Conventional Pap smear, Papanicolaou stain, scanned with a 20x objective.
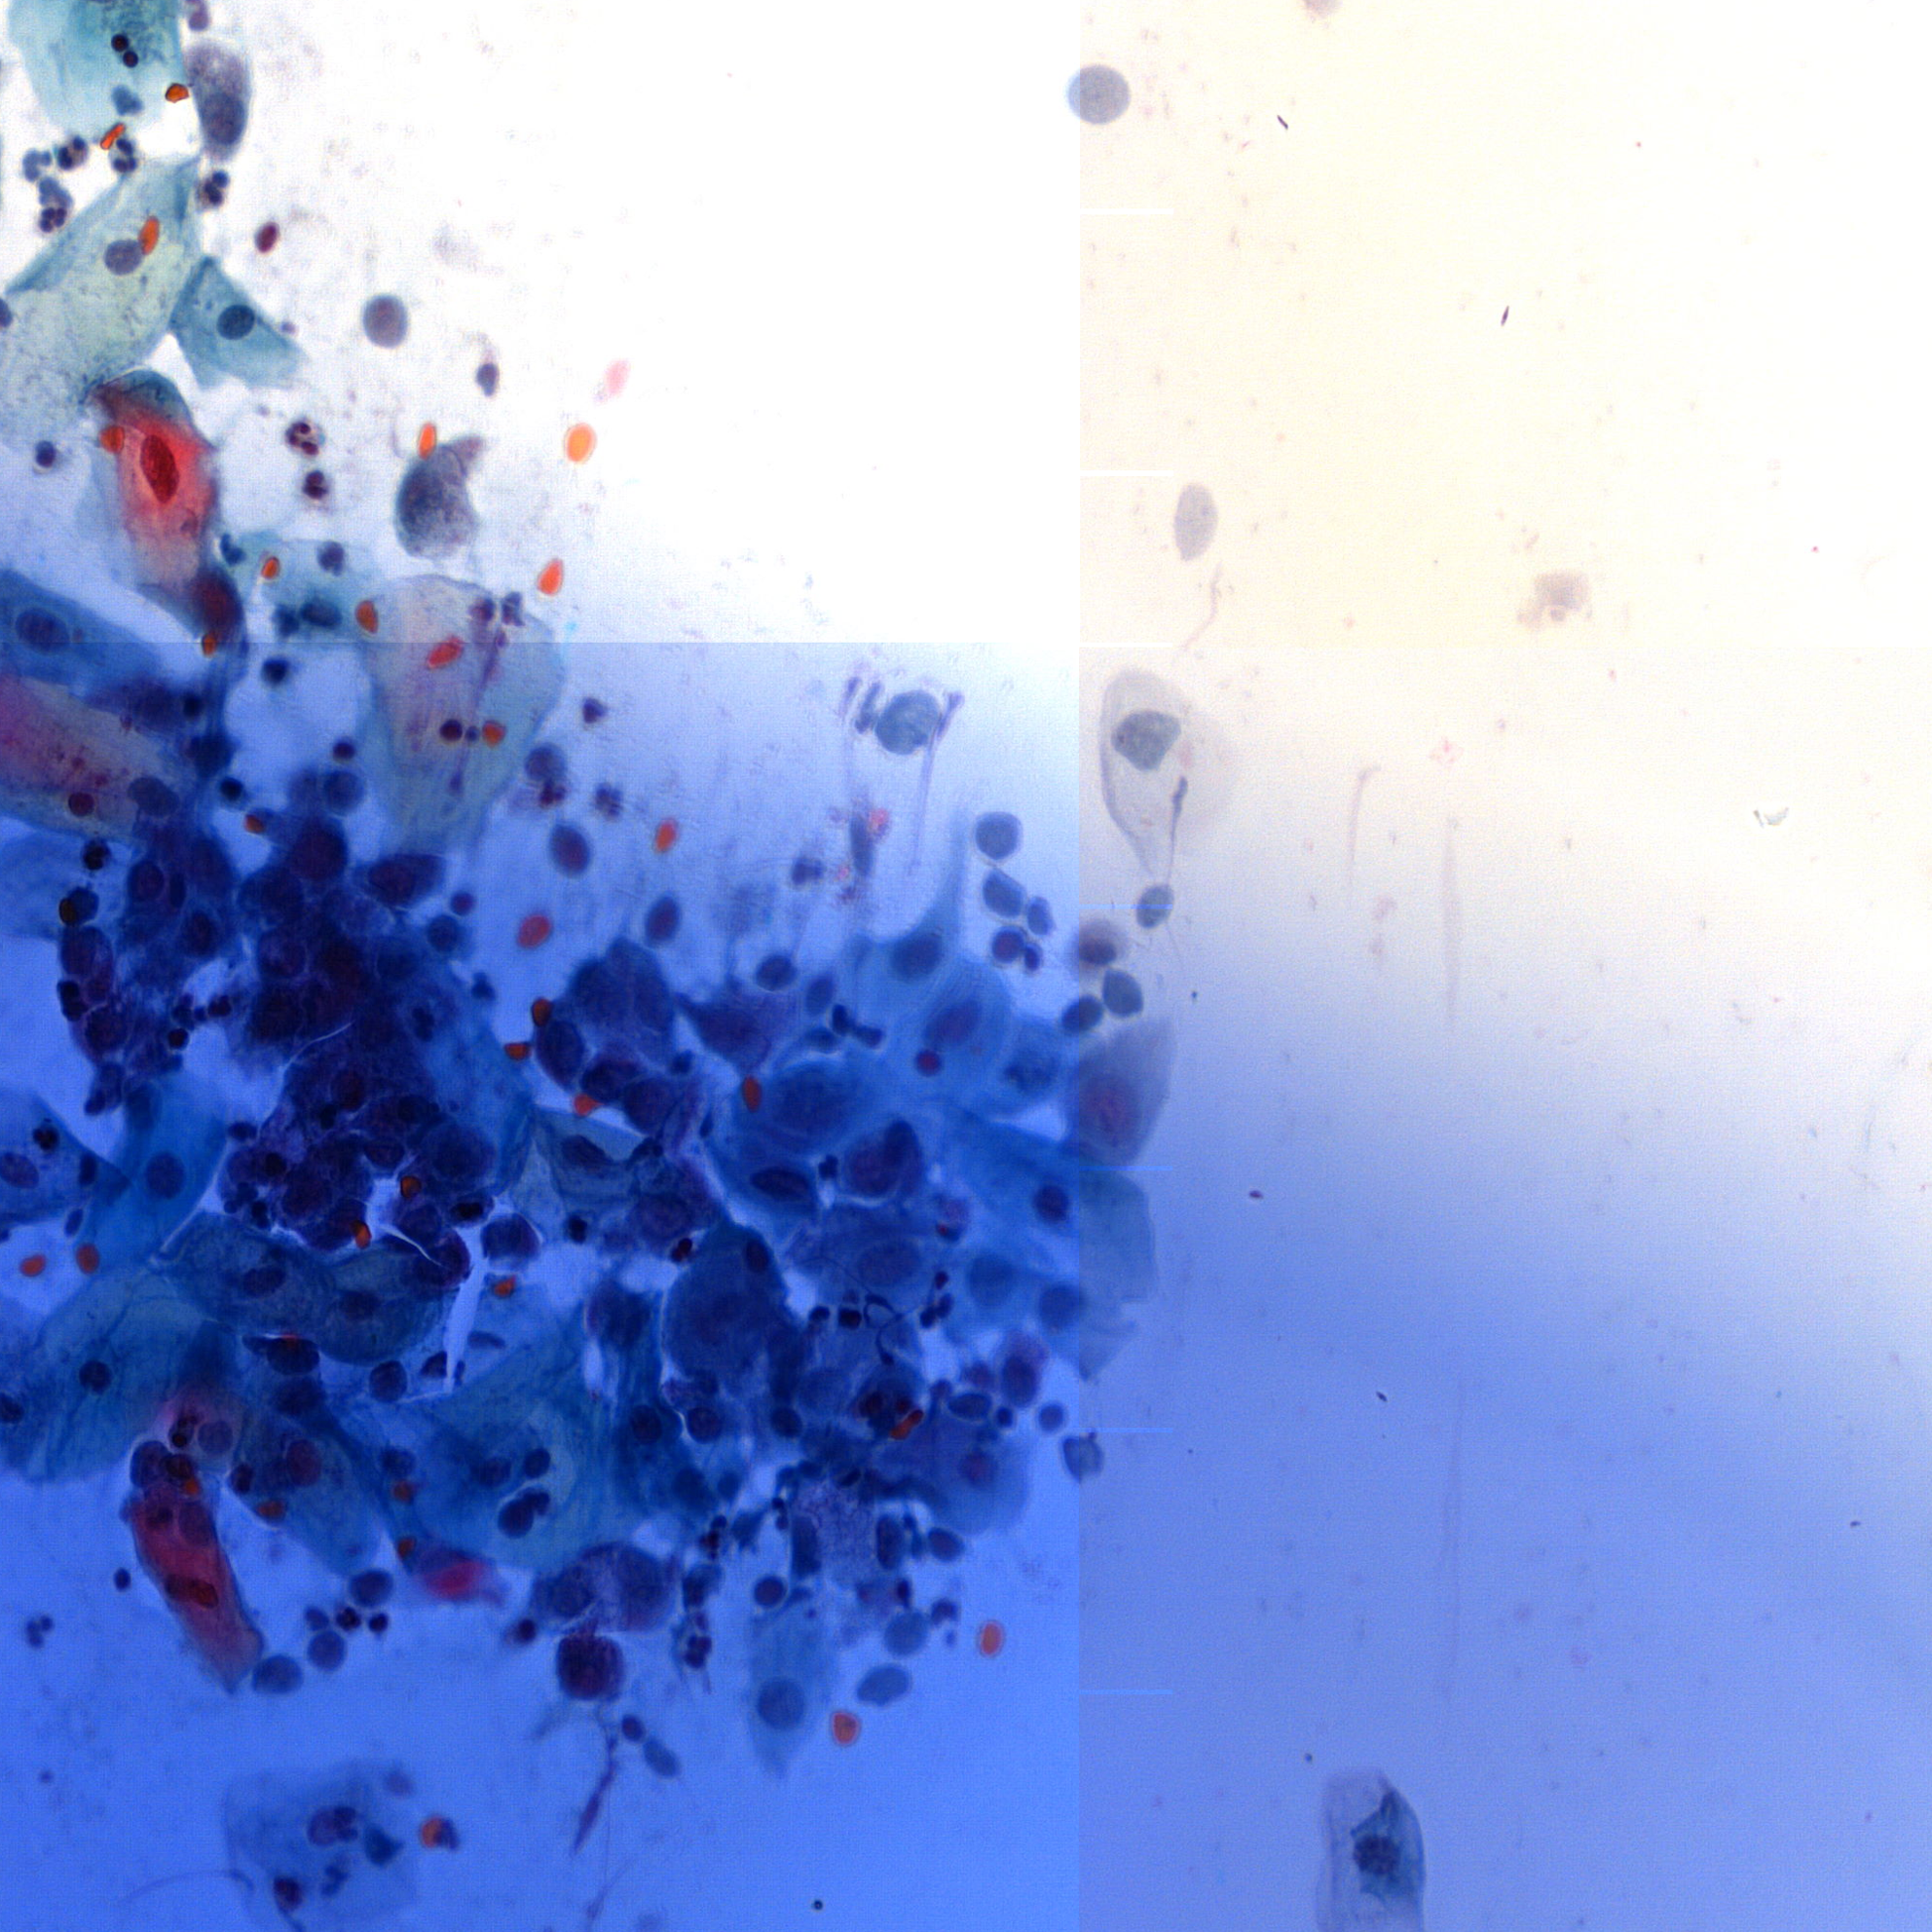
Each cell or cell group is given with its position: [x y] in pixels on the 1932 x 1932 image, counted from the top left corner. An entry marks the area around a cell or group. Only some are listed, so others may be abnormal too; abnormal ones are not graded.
Negative for intraepithelial lesion or malignancy (NILM): [35 955]; [1462 1875]